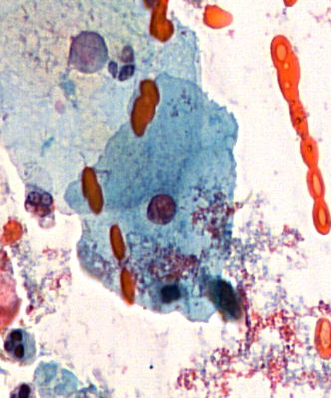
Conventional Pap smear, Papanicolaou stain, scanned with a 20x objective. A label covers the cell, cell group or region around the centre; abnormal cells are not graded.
Read as no epithelial abnormality (NILM).